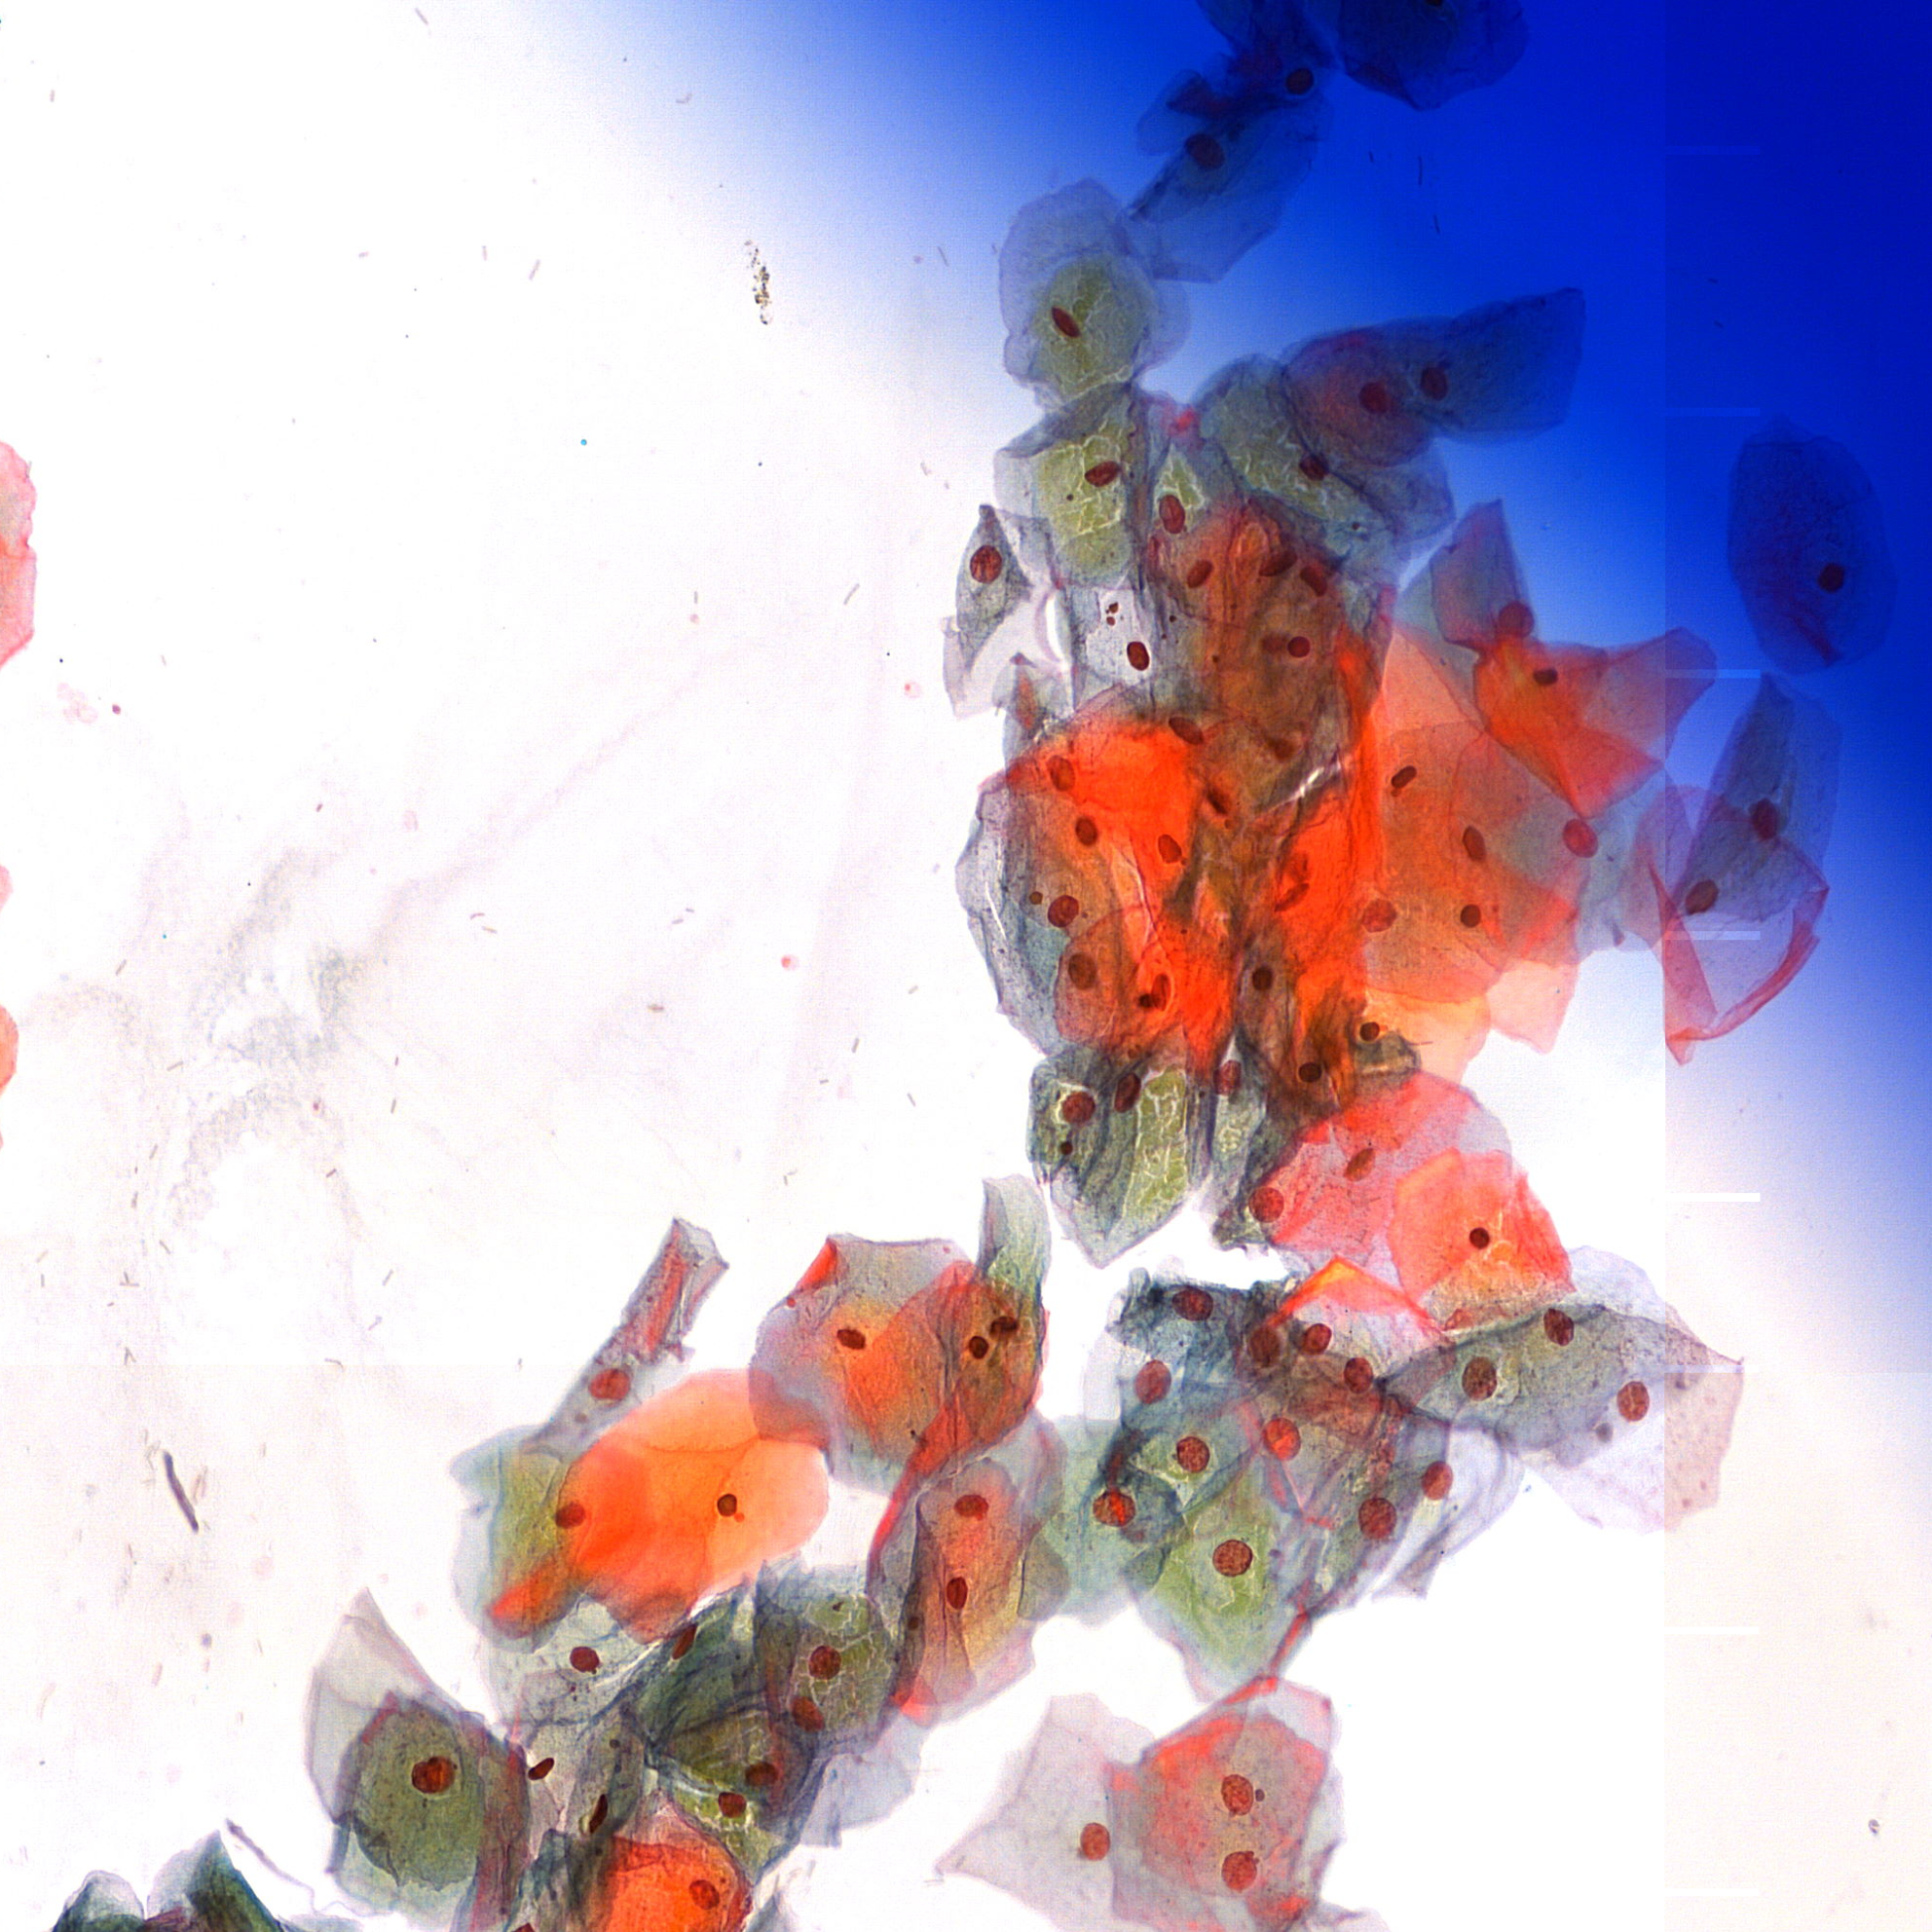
Cervical cytology (conventional smear), Papanicolaou stain.
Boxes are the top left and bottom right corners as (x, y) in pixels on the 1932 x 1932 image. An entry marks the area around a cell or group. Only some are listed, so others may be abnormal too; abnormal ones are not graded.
1. No epithelial abnormality (NILM): (1320, 1071), (1666, 1383)
2. No epithelial abnormality (NILM): (675, 1150), (1140, 1528)
3. Epithelial cell abnormality: (240, 1592), (578, 1931)